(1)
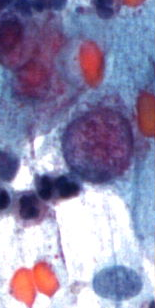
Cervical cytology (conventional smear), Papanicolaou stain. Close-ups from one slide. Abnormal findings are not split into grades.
{"screening_result": "abnormal cells (epithelial cell abnormality)"}
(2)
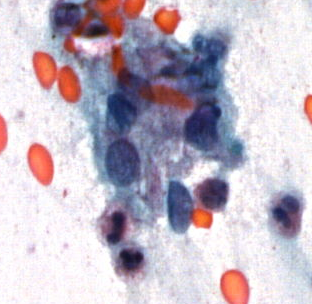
{"screening_result": "abnormal cells (epithelial cell abnormality)"}
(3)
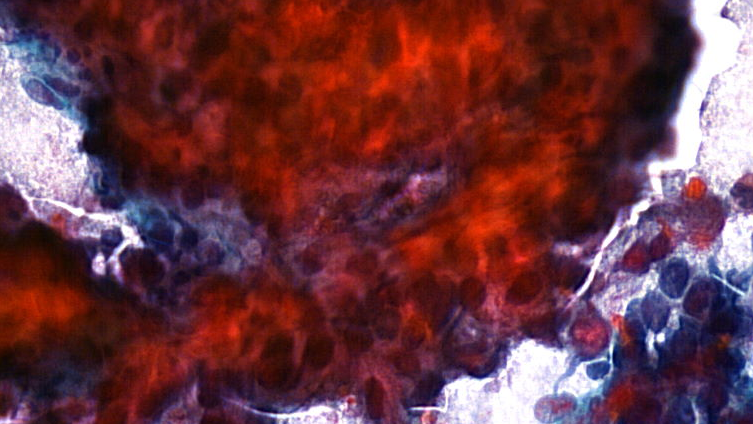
{"screening_result": "abnormal cells (epithelial cell abnormality)"}